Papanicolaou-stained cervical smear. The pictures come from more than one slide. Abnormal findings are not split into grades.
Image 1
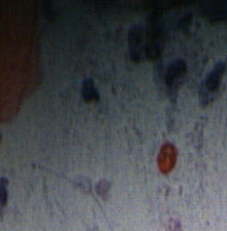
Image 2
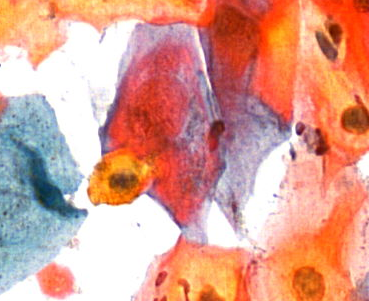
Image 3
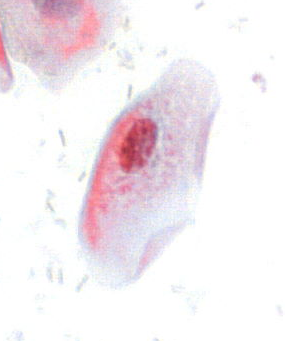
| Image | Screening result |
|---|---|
| 1 | unsuitable for assessment |
| 2 | abnormal cells (epithelial cell abnormality) |
| 3 | no epithelial abnormality (NILM) |